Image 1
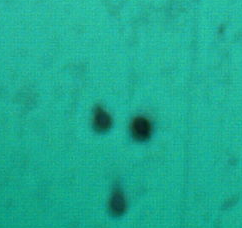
Digitized Pap smear, conventional preparation.
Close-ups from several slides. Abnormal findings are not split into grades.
Screening result: not suitable for evaluation
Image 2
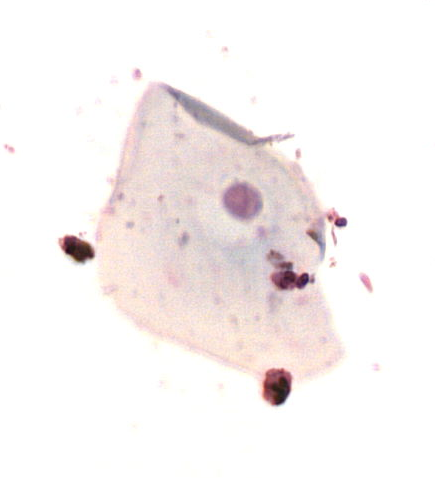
Screening result: normal cells (NILM)
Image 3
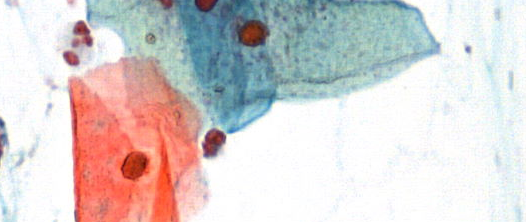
Screening result: normal cells (NILM)
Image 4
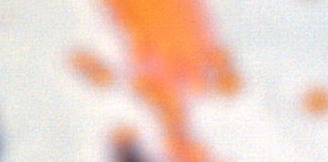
Screening result: not suitable for evaluation
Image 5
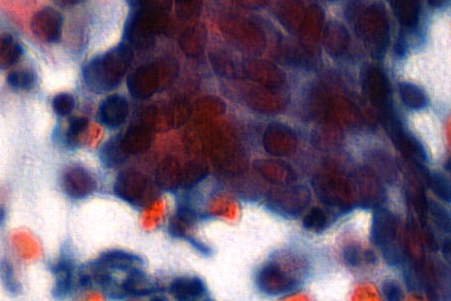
Screening result: abnormal epithelial cells
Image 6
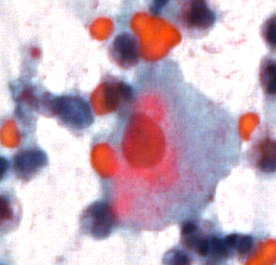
Screening result: abnormal epithelial cells
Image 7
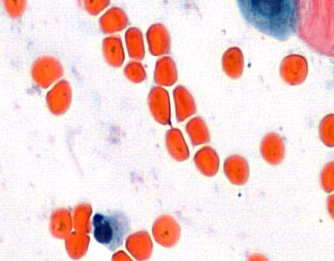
Screening result: not suitable for evaluation
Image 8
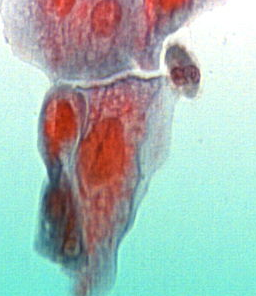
Screening result: abnormal epithelial cells